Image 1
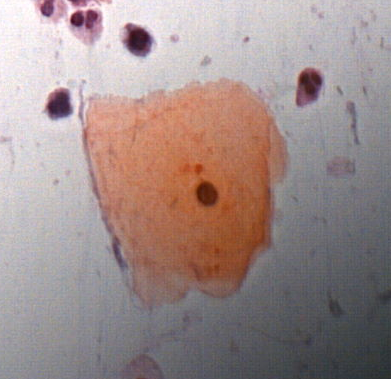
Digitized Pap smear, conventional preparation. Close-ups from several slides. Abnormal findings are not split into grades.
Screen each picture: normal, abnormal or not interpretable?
Read as normal, NILM.
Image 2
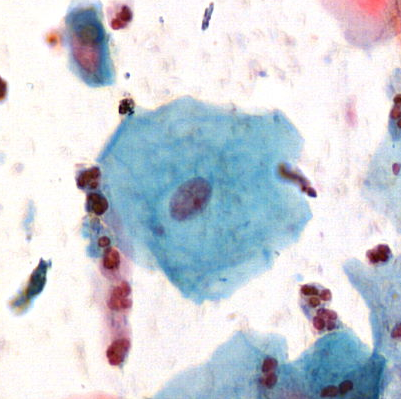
Read as normal, NILM.
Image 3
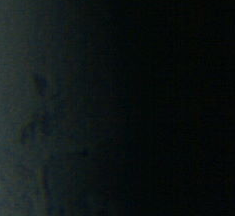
Interpretation: not suitable for evaluation.
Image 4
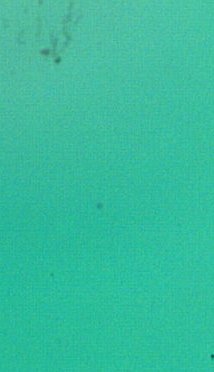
Seen here: not suitable for evaluation.
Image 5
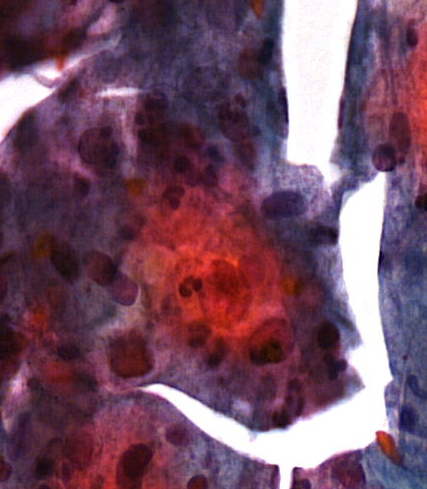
Read as epithelial cell abnormality.
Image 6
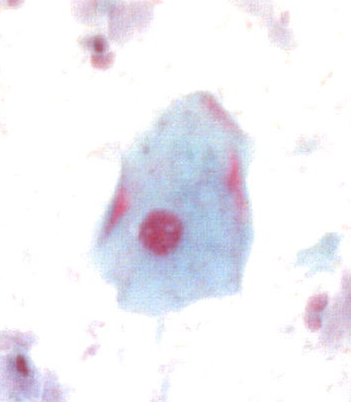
Interpretation: not suitable for evaluation.